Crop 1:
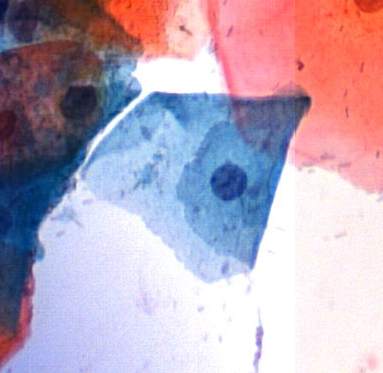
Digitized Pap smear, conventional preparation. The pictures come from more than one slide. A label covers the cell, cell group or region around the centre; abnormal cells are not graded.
Screening result: normal, NILM
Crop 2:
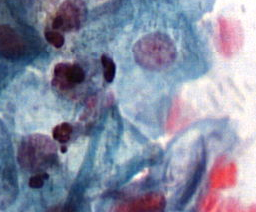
Screening result: normal, NILM
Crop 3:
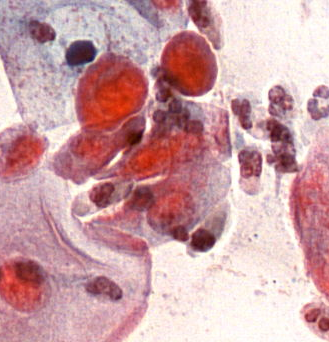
Screening result: epithelial cell abnormality